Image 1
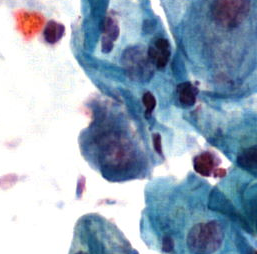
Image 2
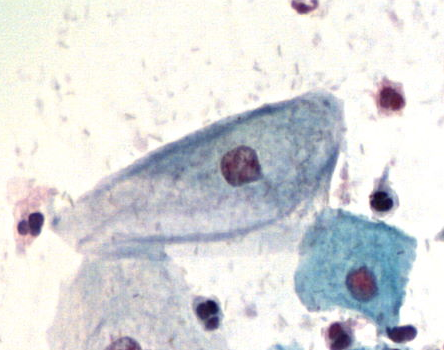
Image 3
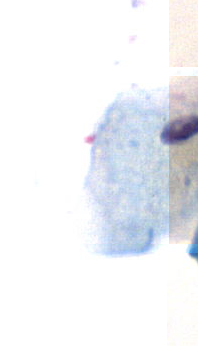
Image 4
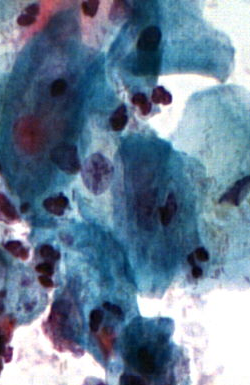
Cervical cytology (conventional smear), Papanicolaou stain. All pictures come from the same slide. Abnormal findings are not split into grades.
Image 1: abnormal cells (epithelial cell abnormality)
Image 2: no epithelial abnormality (NILM)
Image 3: unsuitable for assessment
Image 4: abnormal cells (epithelial cell abnormality)